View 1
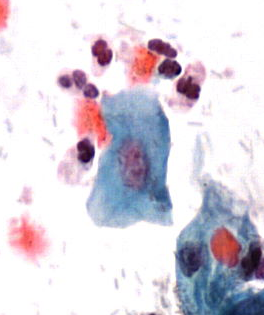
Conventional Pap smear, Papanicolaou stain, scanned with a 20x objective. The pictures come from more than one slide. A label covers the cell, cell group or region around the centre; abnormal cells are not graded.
Screening result: abnormal cells (epithelial cell abnormality)
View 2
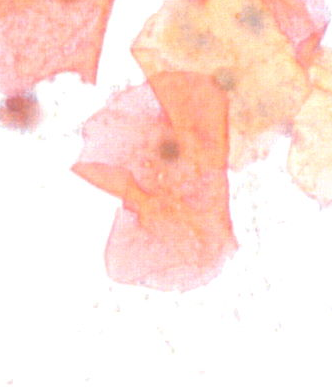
Screening result: normal, NILM
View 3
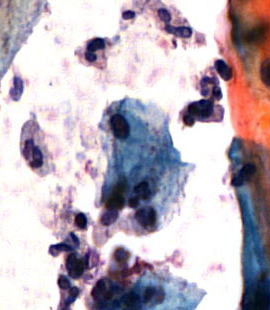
Screening result: normal, NILM